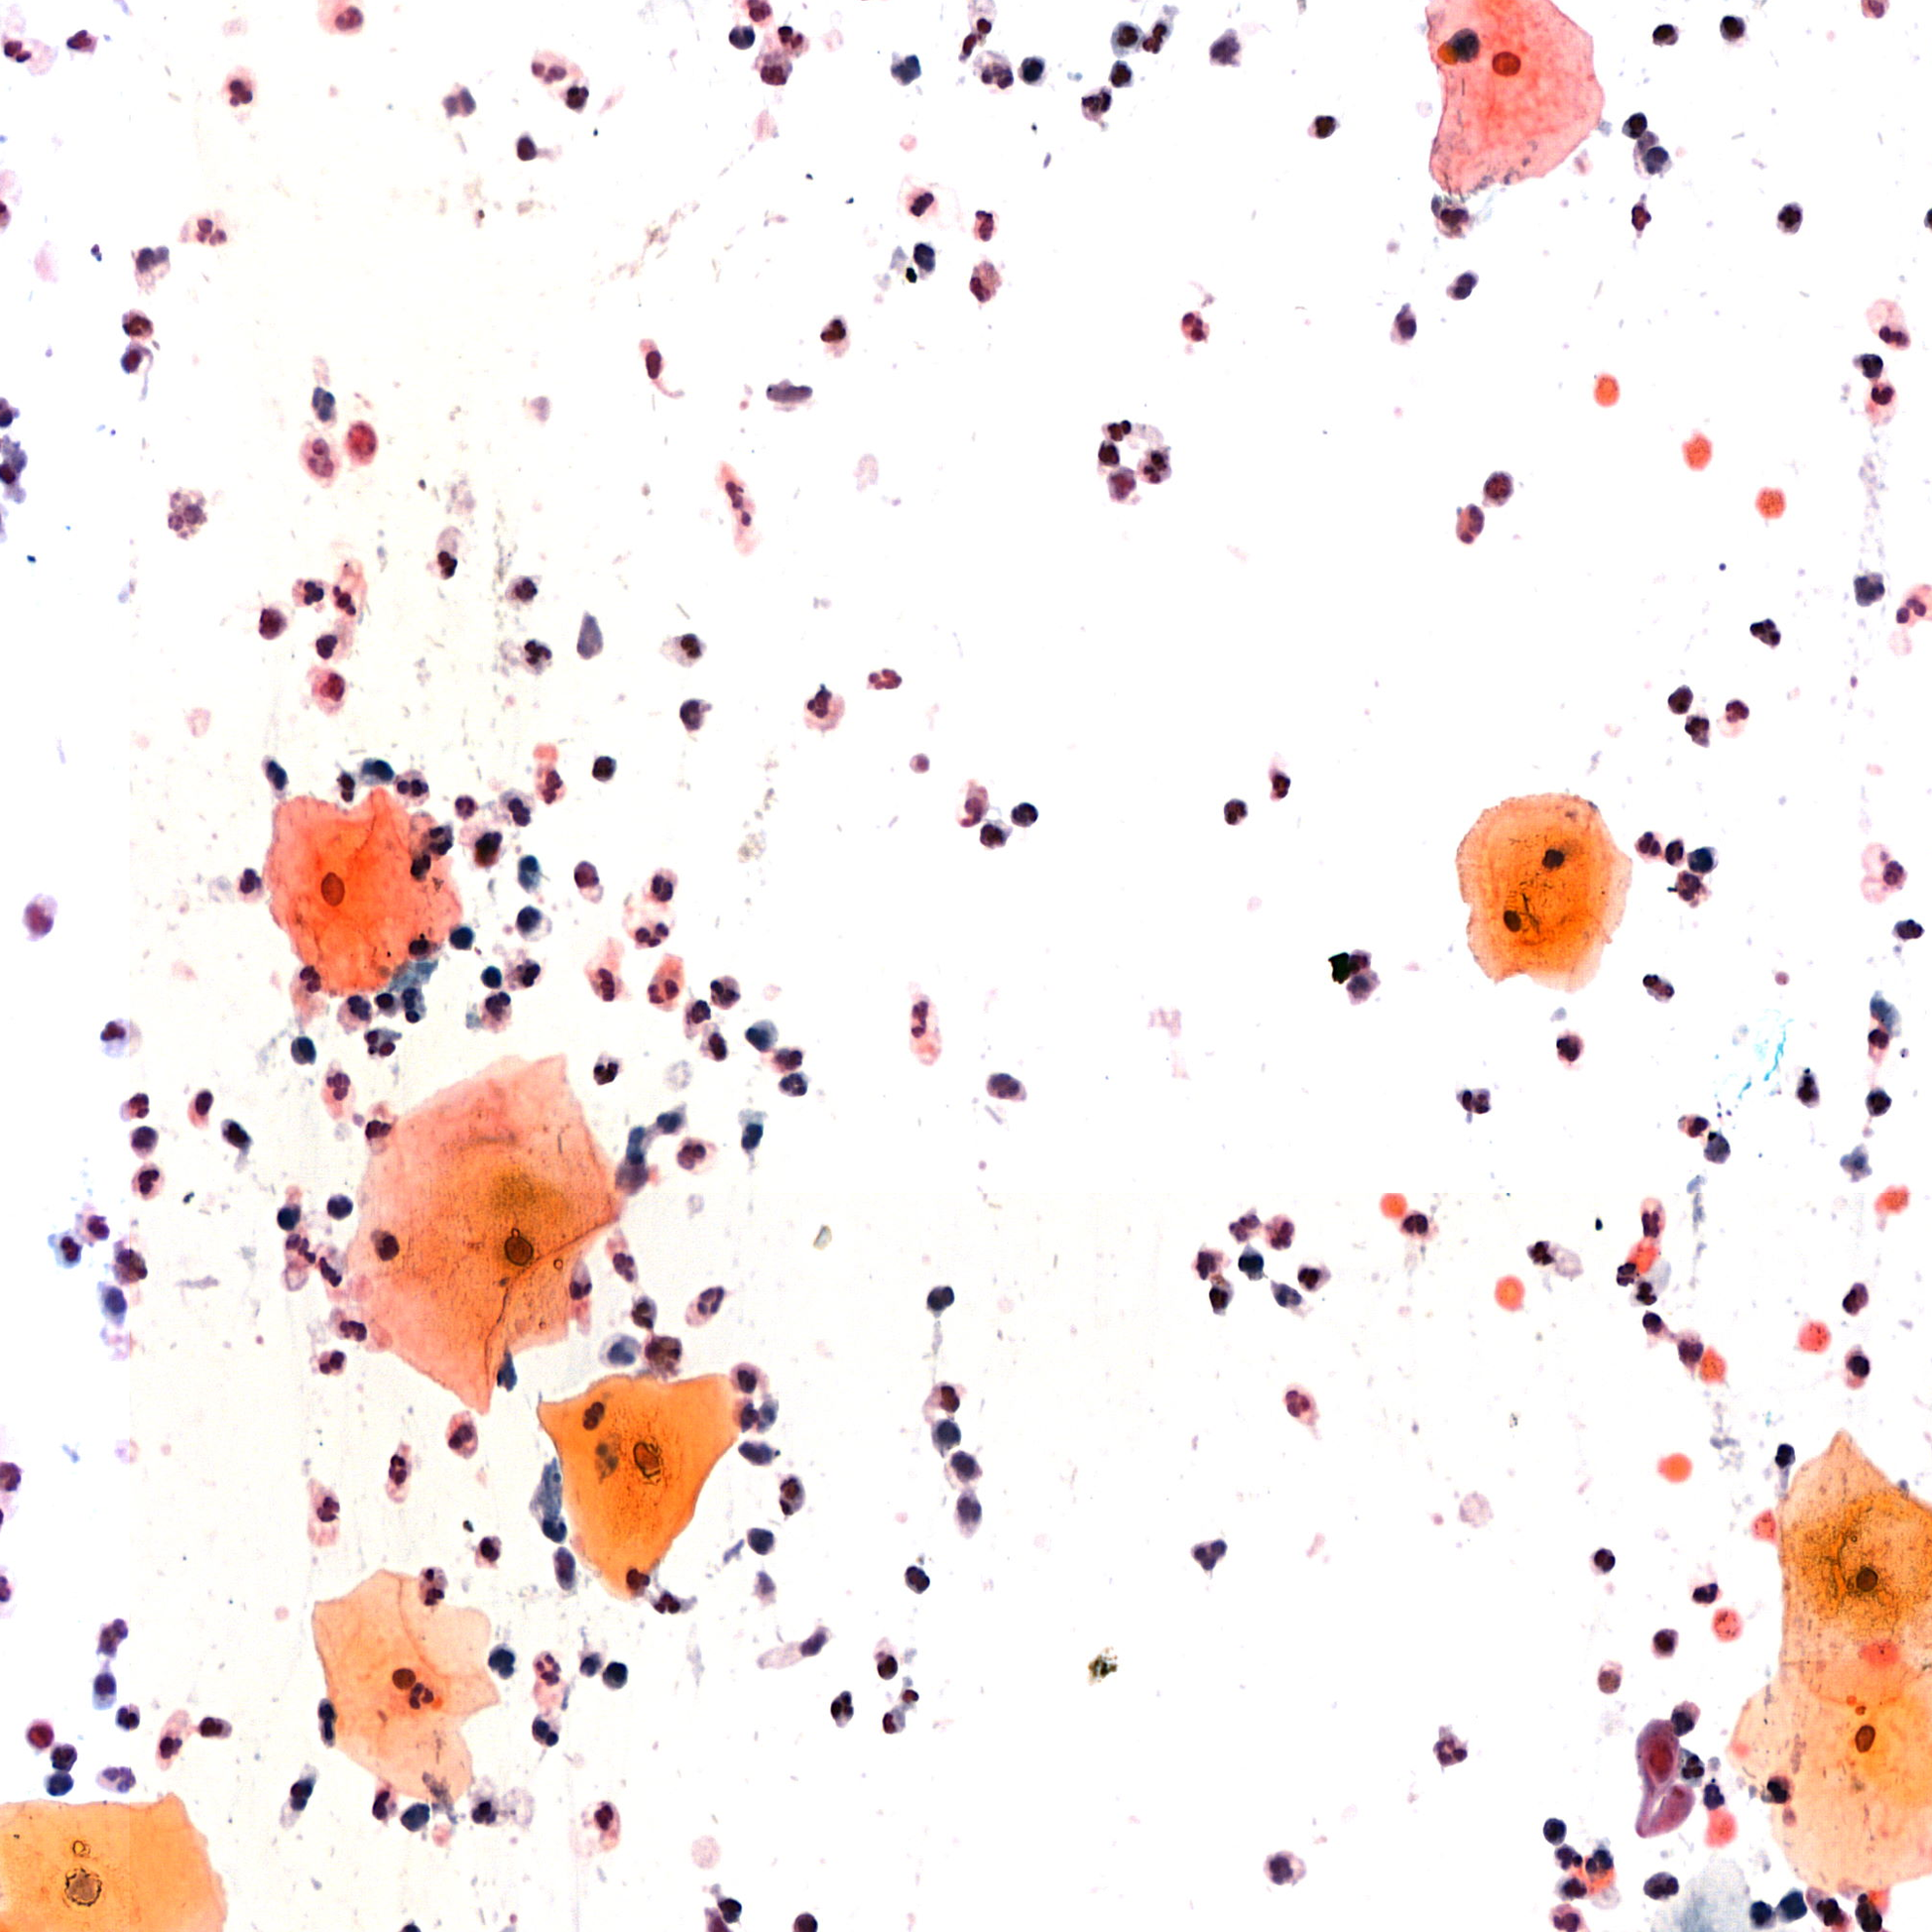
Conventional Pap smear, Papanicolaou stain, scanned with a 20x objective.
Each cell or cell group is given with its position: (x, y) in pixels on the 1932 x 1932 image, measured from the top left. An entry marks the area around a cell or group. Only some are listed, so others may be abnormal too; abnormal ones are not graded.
Normal cells (NILM): (1518, 135); (1547, 891); (370, 908); (476, 1232); (643, 1484); (415, 1705)